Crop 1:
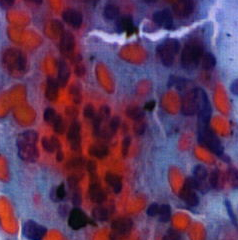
Conventional Pap smear, Papanicolaou stain, scanned with a 20x objective.
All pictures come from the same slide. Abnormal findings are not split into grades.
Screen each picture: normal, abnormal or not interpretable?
Seen here: not interpretable.
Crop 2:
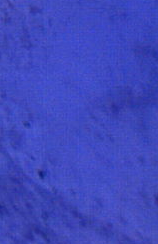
Not interpretable.
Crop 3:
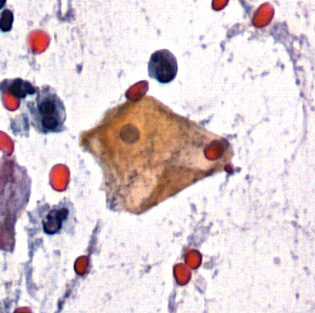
No epithelial abnormality (NILM).